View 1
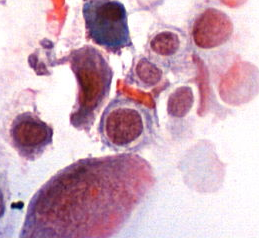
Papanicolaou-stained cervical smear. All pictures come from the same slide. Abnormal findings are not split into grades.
Seen here: epithelial cell abnormality.
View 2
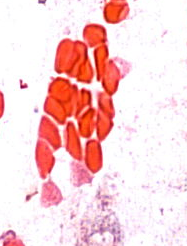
Not suitable for evaluation.
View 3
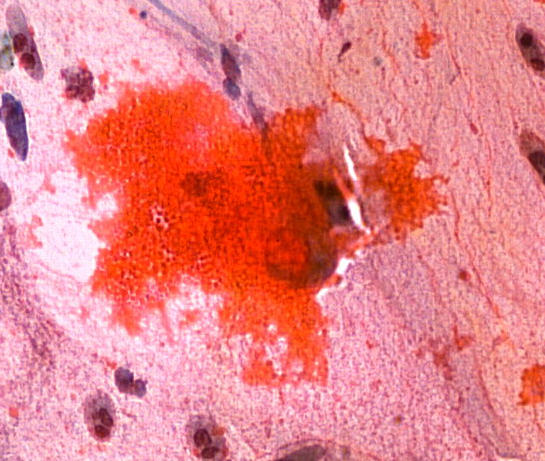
Classified as not suitable for evaluation.
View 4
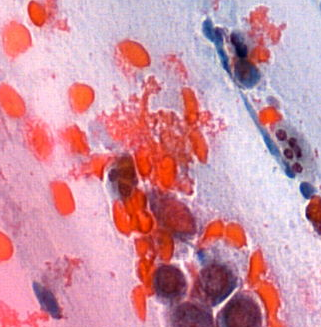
Not suitable for evaluation.